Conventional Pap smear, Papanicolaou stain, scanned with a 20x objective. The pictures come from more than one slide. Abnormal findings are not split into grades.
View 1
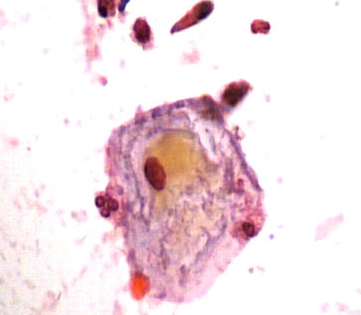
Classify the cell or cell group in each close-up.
Seen here: normal cells (NILM).
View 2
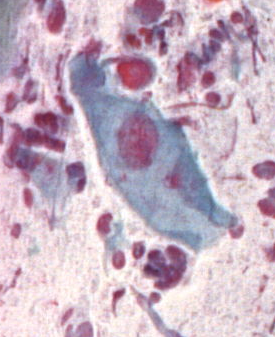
Read as abnormal cells (epithelial cell abnormality).
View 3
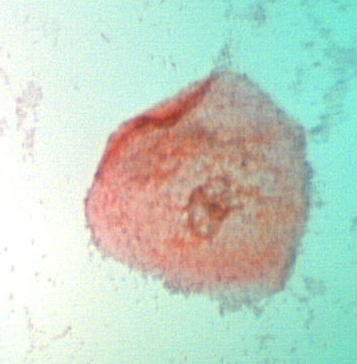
Seen here: not suitable for evaluation.